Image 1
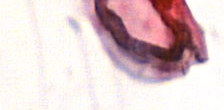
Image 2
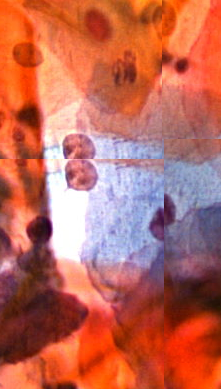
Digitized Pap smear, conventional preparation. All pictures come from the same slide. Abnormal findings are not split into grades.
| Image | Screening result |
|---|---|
| 1 | not suitable for evaluation |
| 2 | not suitable for evaluation |